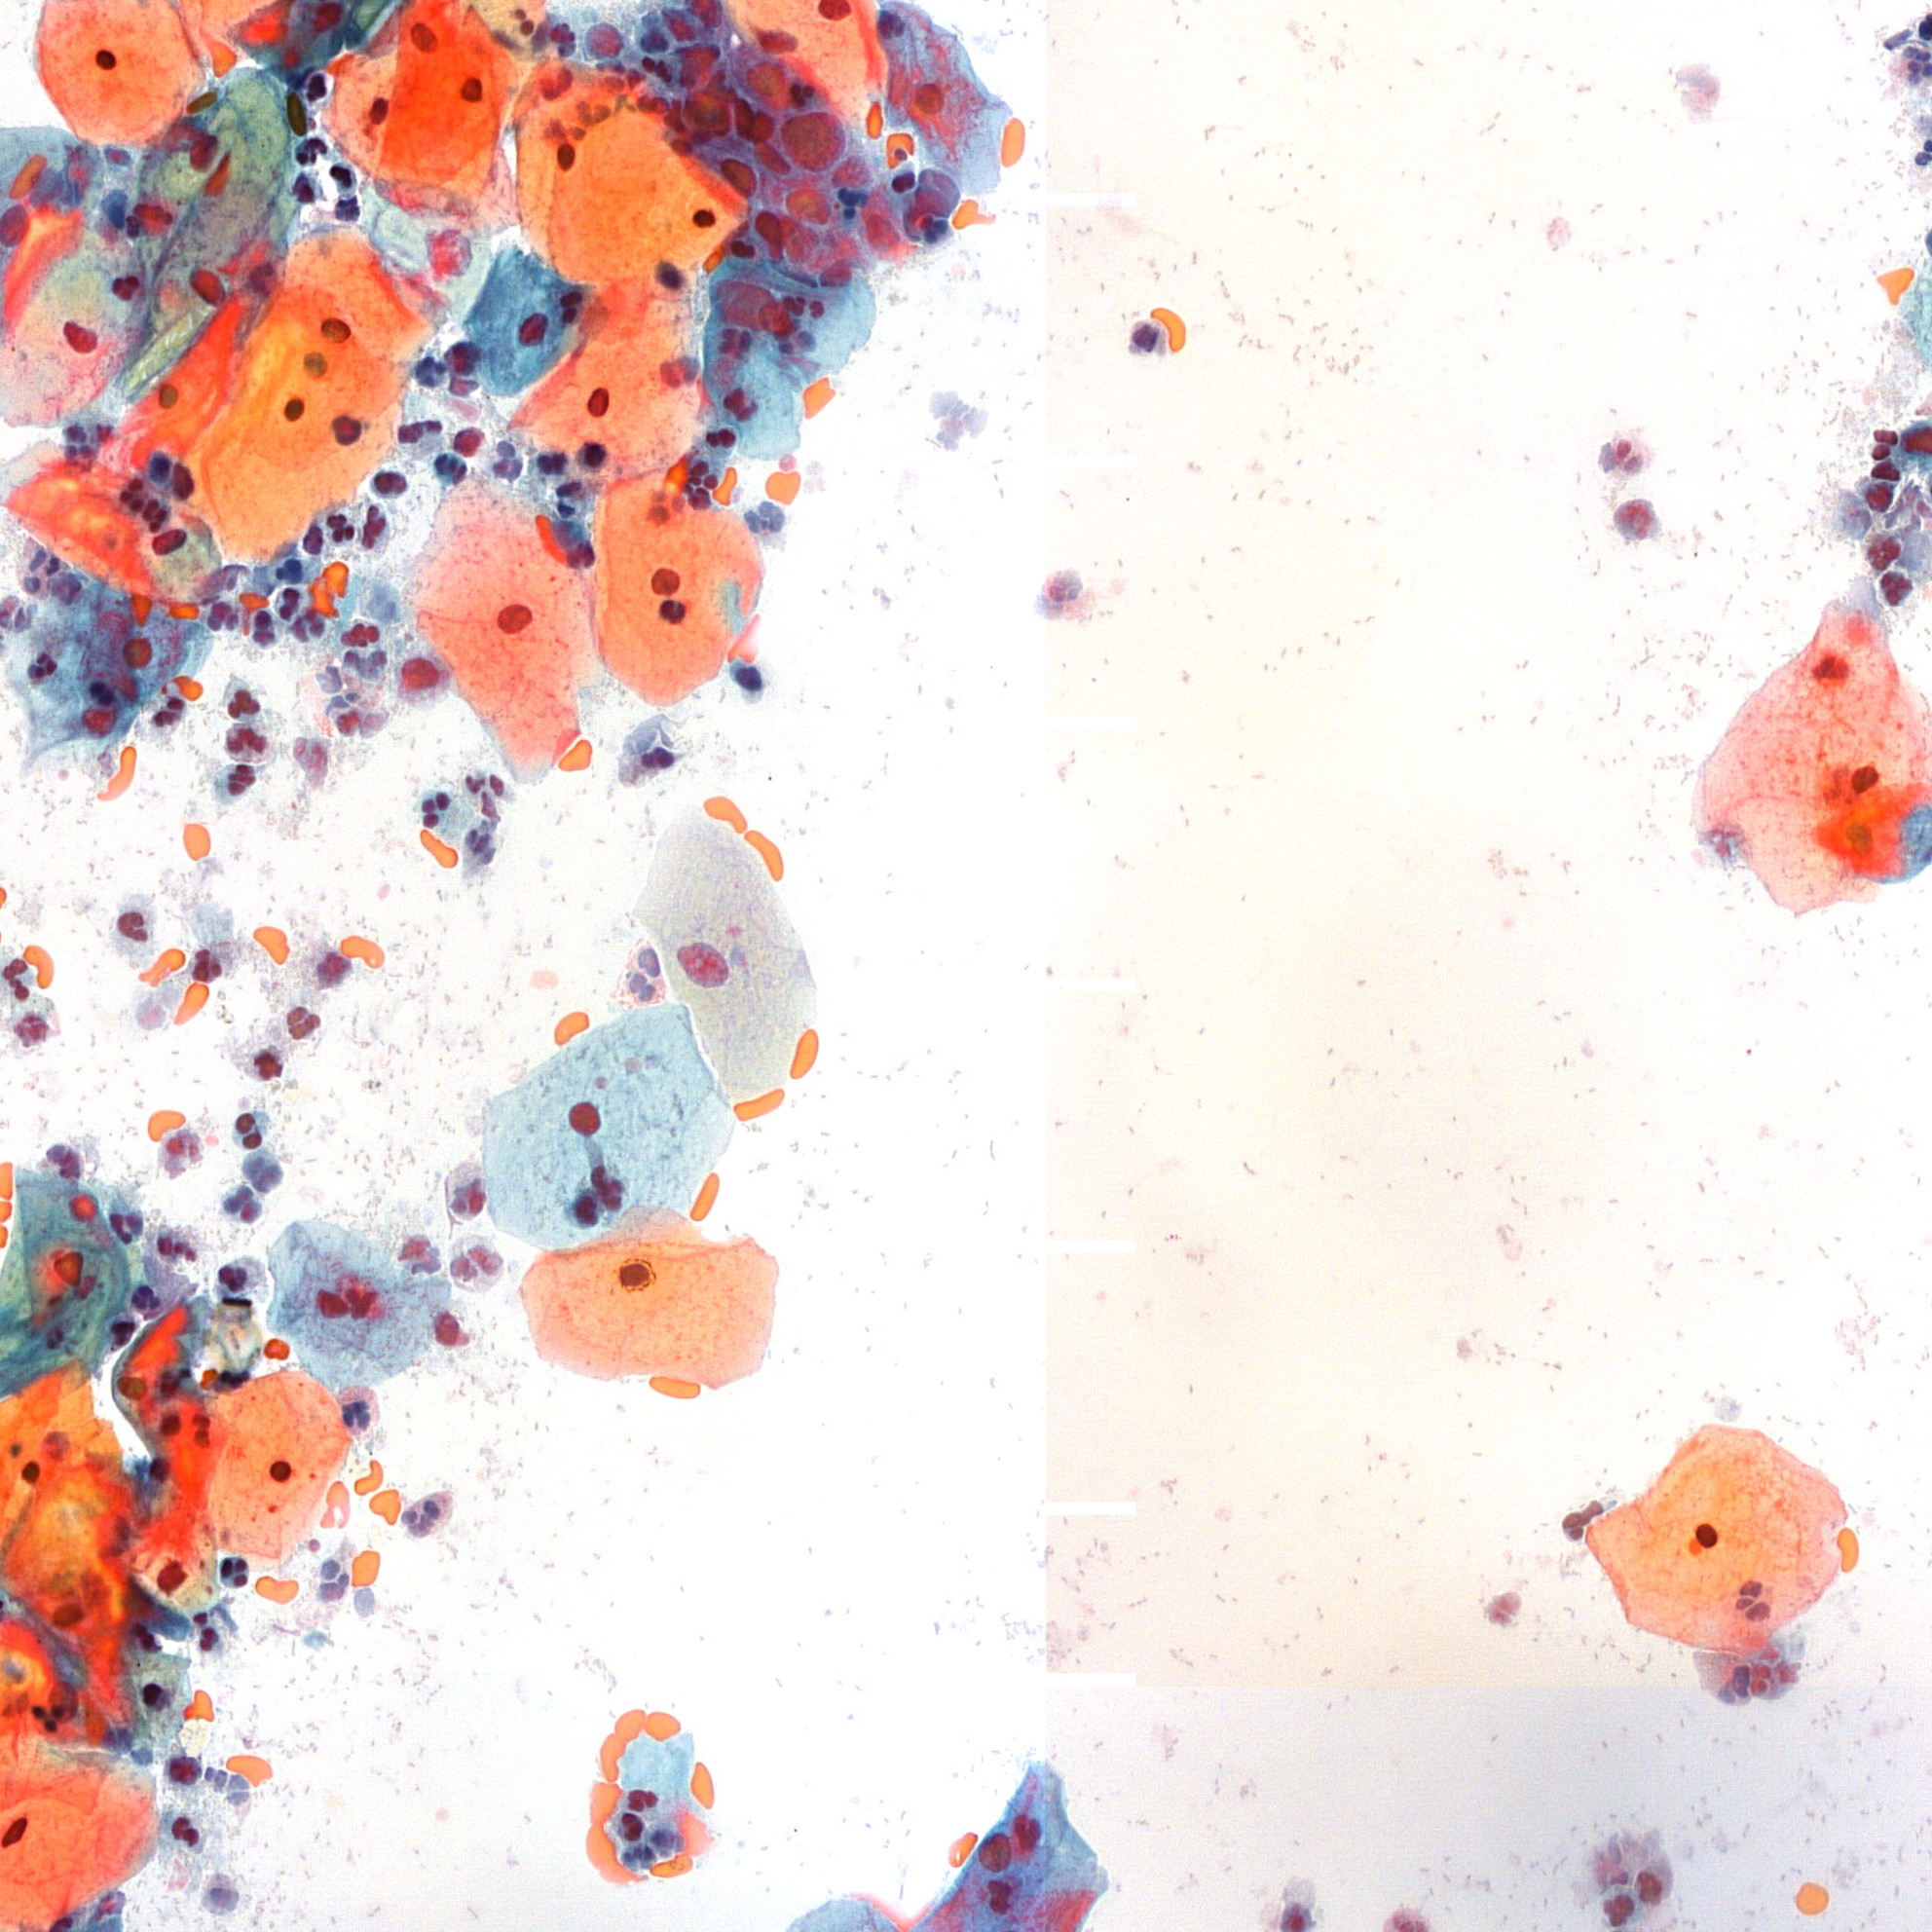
Cervical cytology (conventional smear), Papanicolaou stain.
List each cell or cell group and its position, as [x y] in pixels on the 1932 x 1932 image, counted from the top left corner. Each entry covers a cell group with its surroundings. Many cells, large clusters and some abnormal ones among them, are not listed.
No epithelial abnormality (NILM): [126 653]; [67 1279]; [360 1305]